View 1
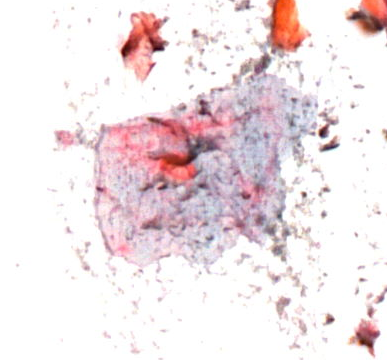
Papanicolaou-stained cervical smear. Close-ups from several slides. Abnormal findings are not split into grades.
Seen here: not interpretable.
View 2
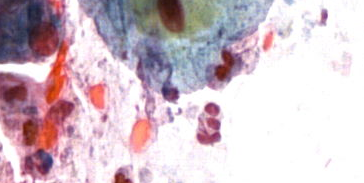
Seen here: not interpretable.
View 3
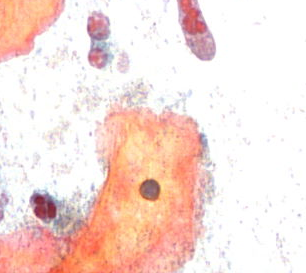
Normal, NILM.
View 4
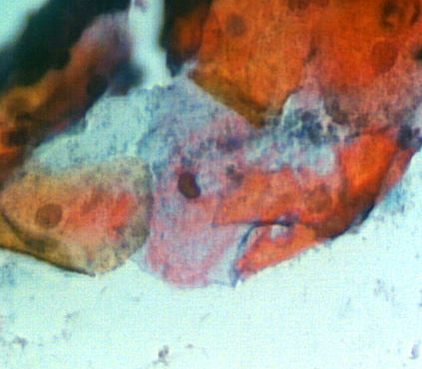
Classified as normal, NILM.